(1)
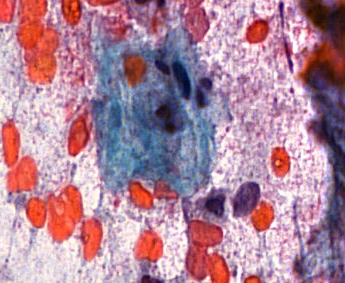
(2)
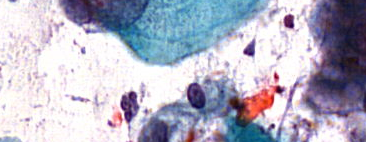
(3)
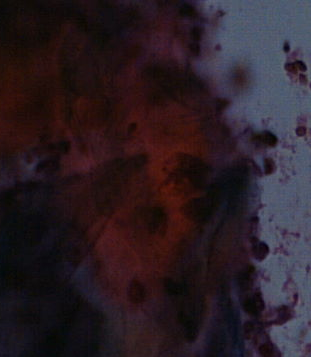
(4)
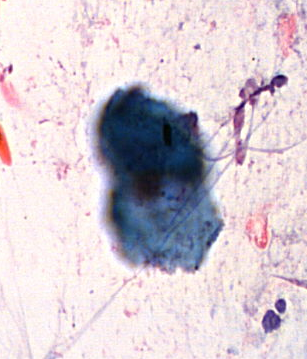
Digitized Pap smear, conventional preparation.
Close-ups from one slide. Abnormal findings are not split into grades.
Image 1: unsuitable for assessment
Image 2: unsuitable for assessment
Image 3: unsuitable for assessment
Image 4: unsuitable for assessment